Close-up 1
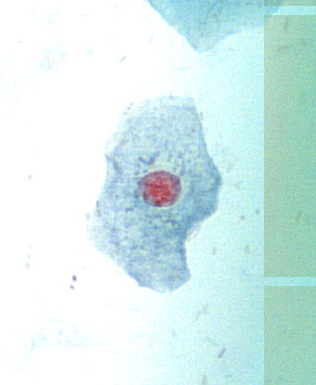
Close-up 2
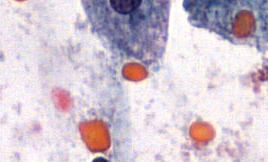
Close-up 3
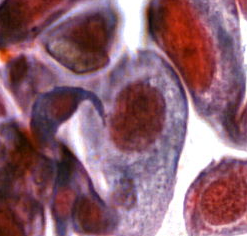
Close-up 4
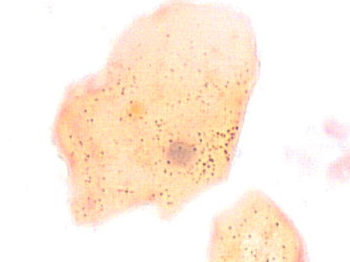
Conventional Pap smear, Papanicolaou stain, scanned with a 20x objective.
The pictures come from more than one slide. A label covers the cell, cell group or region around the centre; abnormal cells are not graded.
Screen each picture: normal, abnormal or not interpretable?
Close-up 1: normal cells (NILM)
Close-up 2: not suitable for evaluation
Close-up 3: epithelial cell abnormality
Close-up 4: not suitable for evaluation